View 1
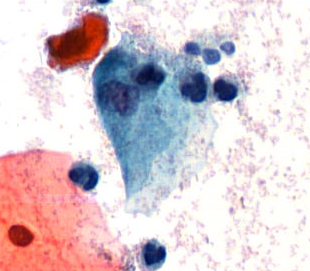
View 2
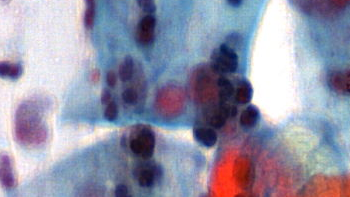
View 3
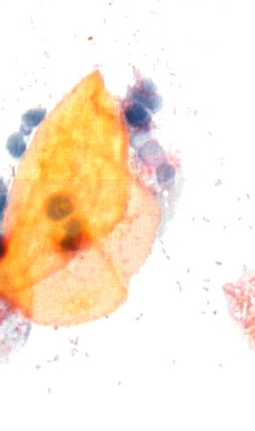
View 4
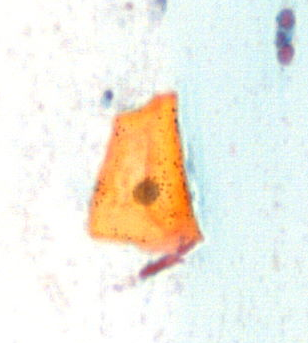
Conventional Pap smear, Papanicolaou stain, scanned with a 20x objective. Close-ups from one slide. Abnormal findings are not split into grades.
View 1: epithelial cell abnormality
View 2: normal, NILM
View 3: normal, NILM
View 4: normal, NILM